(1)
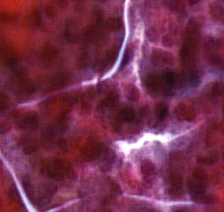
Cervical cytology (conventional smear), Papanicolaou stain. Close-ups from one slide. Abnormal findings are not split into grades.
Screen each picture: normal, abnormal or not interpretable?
Seen here: not interpretable.
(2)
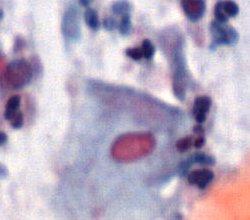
Classified as not interpretable.
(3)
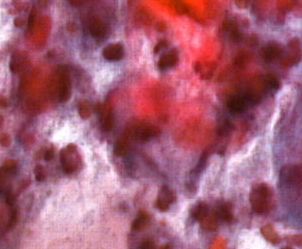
Seen here: not interpretable.
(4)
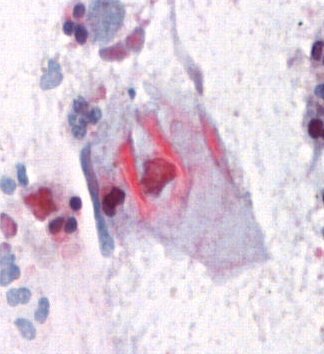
Interpretation: epithelial cell abnormality.